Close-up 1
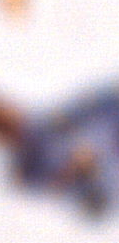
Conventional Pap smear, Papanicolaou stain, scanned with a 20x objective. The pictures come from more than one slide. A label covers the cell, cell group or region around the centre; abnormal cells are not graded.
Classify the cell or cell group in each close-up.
Read as unsuitable for assessment.
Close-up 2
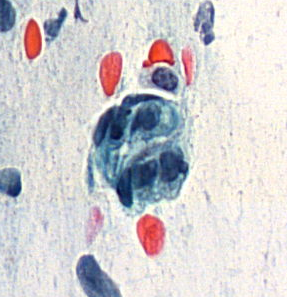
Read as no epithelial abnormality (NILM).
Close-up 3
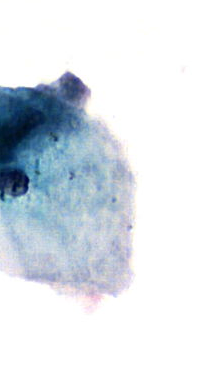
Read as no epithelial abnormality (NILM).
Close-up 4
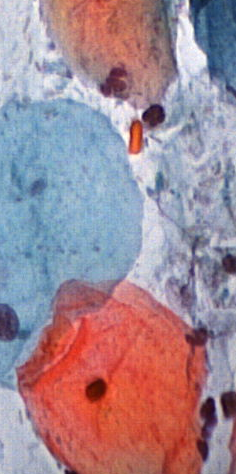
Interpretation: no epithelial abnormality (NILM).
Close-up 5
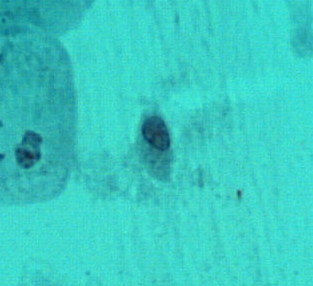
Seen here: no epithelial abnormality (NILM).
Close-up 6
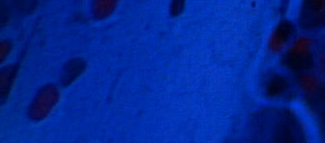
Read as unsuitable for assessment.